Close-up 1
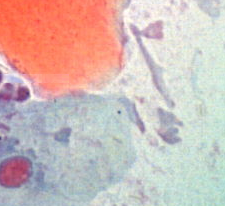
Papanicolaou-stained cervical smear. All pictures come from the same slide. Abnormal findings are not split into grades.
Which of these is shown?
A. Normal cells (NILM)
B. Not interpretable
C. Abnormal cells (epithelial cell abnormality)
A. Normal cells (NILM)
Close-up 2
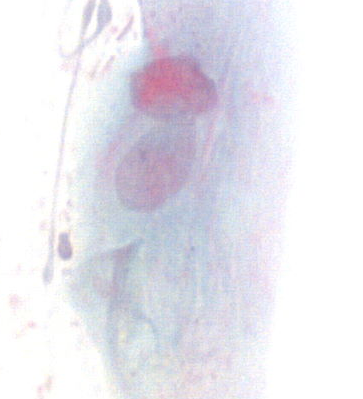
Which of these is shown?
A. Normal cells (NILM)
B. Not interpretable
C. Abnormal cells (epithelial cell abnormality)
C. Abnormal cells (epithelial cell abnormality)
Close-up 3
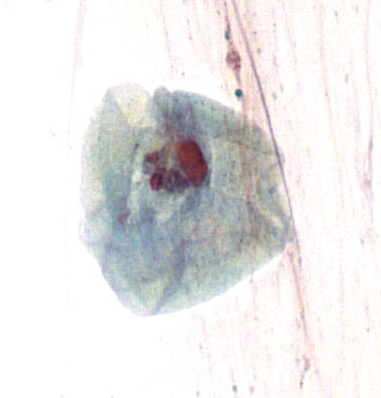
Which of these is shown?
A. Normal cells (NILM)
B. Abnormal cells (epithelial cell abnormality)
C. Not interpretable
A. Normal cells (NILM)